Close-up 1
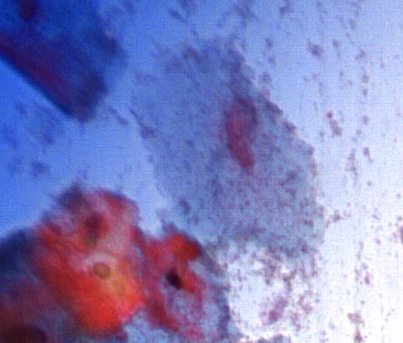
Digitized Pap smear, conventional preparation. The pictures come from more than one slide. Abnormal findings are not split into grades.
Interpretation: not interpretable.
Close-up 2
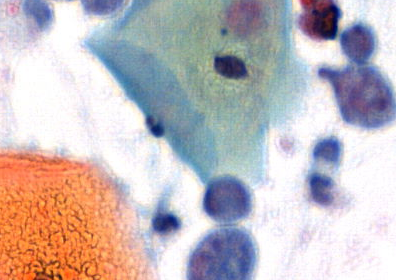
Not interpretable.
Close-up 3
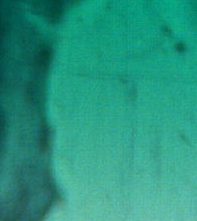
Interpretation: not interpretable.
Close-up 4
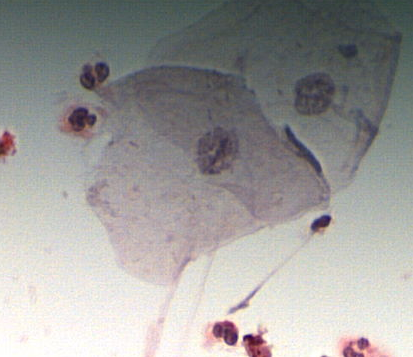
Seen here: negative for intraepithelial lesion or malignancy (NILM).